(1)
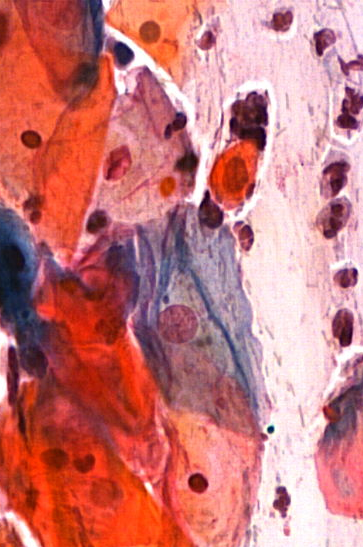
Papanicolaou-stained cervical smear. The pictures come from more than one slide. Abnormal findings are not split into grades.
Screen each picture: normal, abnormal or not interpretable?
Read as no epithelial abnormality (NILM).
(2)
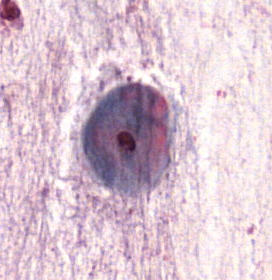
Seen here: no epithelial abnormality (NILM).
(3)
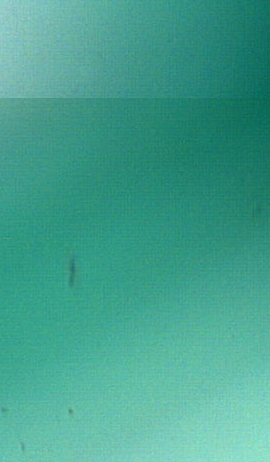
Read as not suitable for evaluation.
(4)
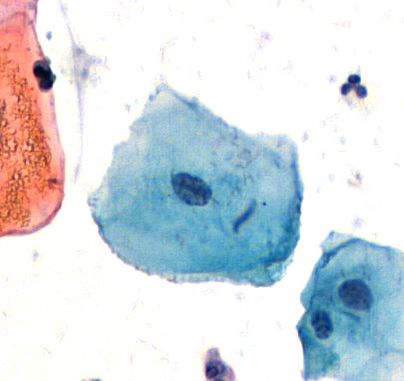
No epithelial abnormality (NILM).
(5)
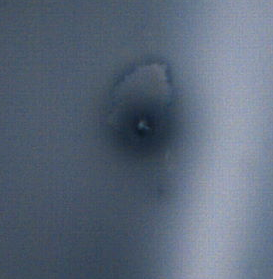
Read as not suitable for evaluation.